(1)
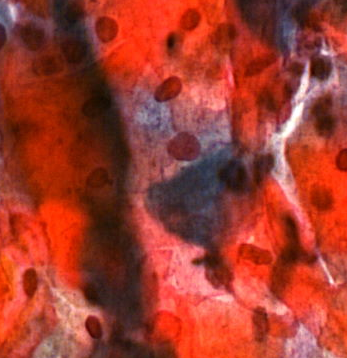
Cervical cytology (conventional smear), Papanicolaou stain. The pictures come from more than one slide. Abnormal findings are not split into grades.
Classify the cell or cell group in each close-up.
Classified as unsuitable for assessment.
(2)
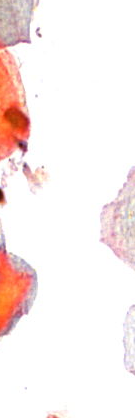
Unsuitable for assessment.
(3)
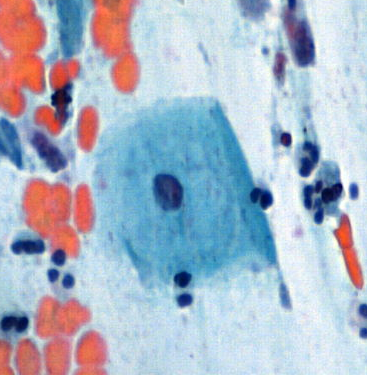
Interpretation: no epithelial abnormality (NILM).
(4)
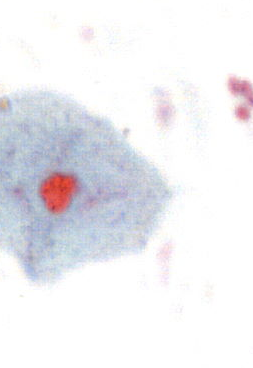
Interpretation: no epithelial abnormality (NILM).